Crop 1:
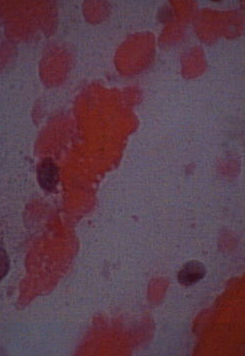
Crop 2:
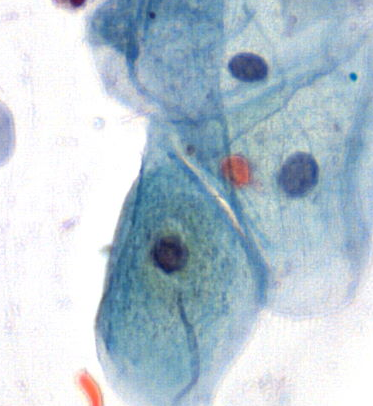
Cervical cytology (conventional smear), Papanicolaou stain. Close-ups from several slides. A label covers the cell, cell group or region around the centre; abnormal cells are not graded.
{"crop_1": "not interpretable", "crop_2": "normal cells (NILM)"}